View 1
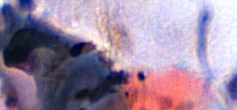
Conventional Pap smear, Papanicolaou stain, scanned with a 20x objective.
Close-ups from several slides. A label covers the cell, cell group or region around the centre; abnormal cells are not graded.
Seen here: not interpretable.
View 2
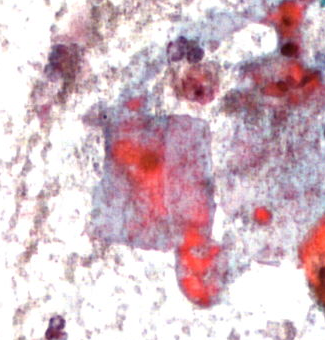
No epithelial abnormality (NILM).
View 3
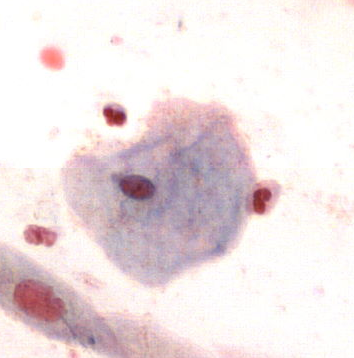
Abnormal cells (epithelial cell abnormality).
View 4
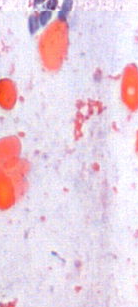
Seen here: not interpretable.
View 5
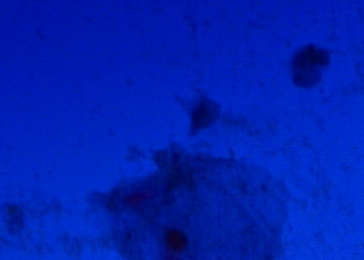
Not interpretable.